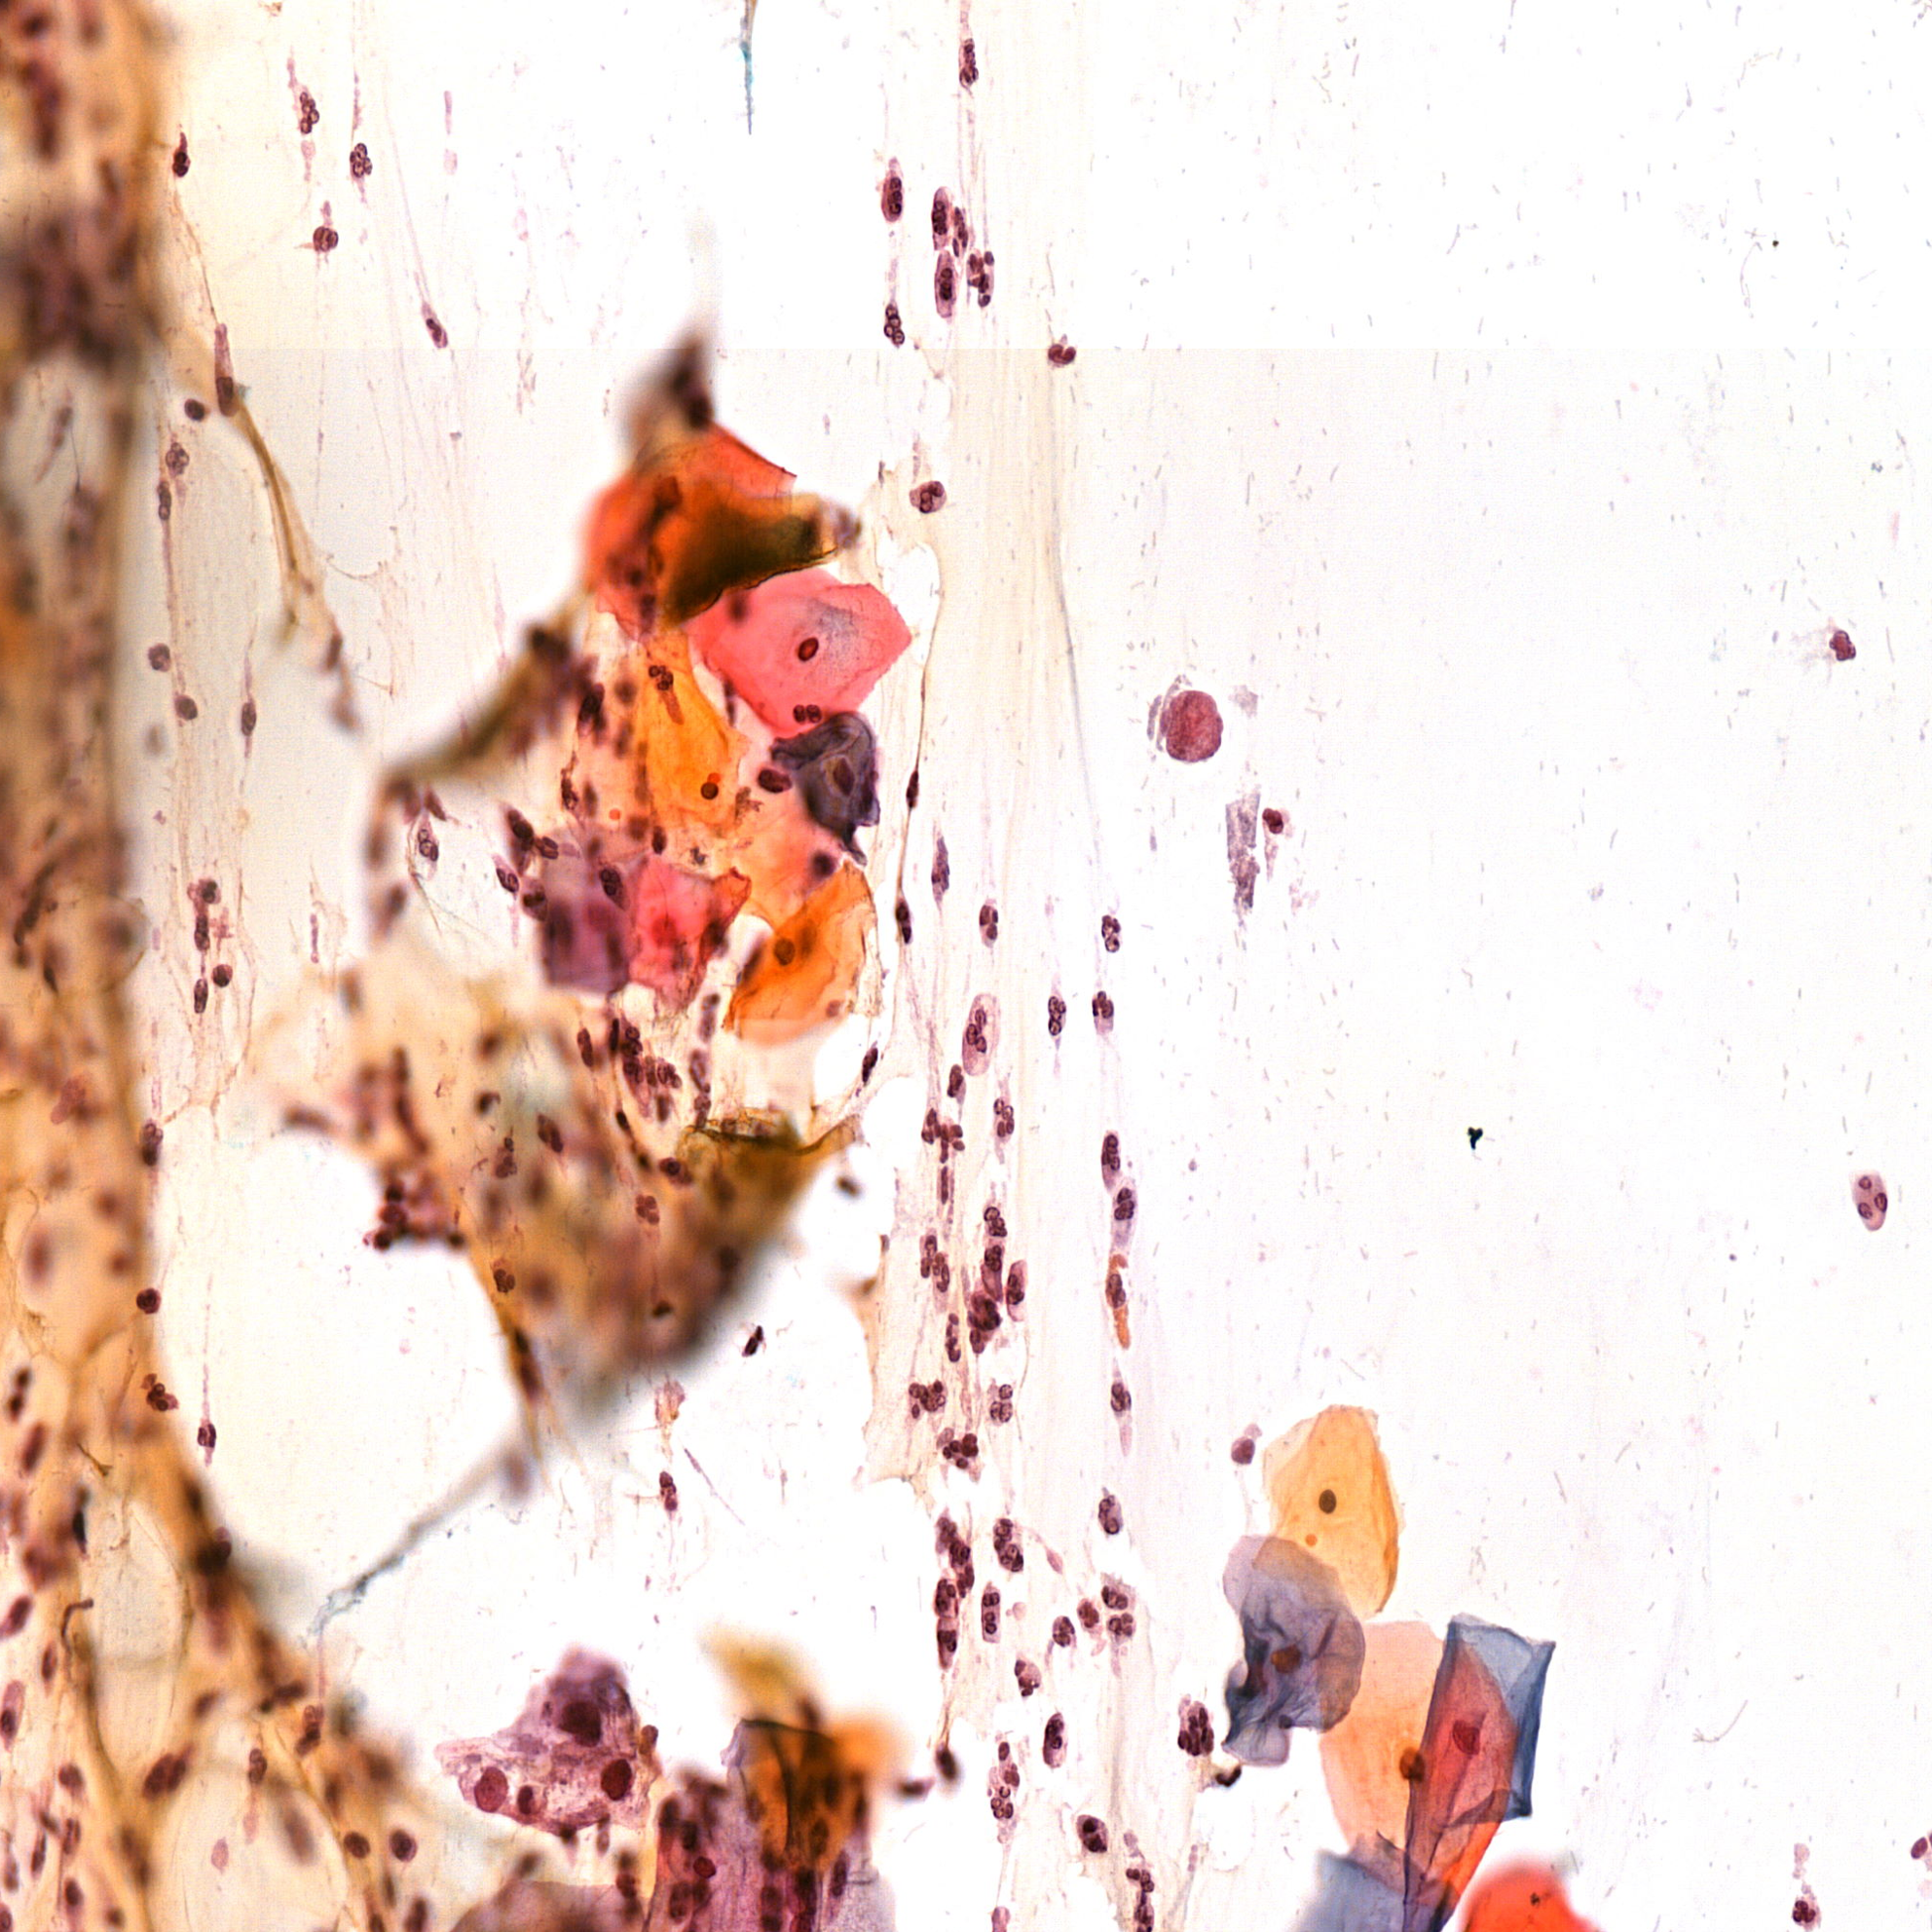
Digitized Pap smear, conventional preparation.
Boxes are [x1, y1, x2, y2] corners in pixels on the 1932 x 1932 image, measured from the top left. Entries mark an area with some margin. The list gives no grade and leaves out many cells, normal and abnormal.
Epithelial cell abnormality: [419, 1567, 748, 1884]
Normal, NILM: [1136, 1451, 1458, 1841]; [1322, 1532, 1638, 1921]